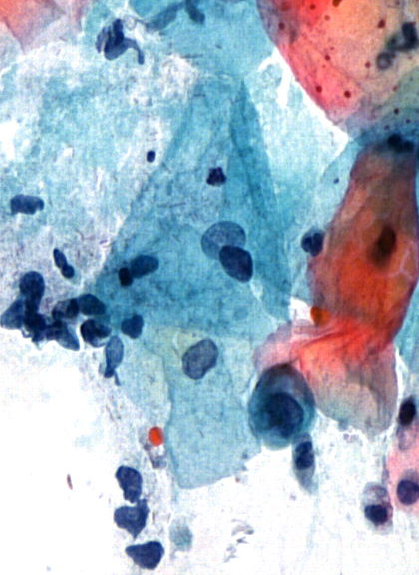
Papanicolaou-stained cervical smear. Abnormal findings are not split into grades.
{"screening_result": "normal cells (NILM)"}